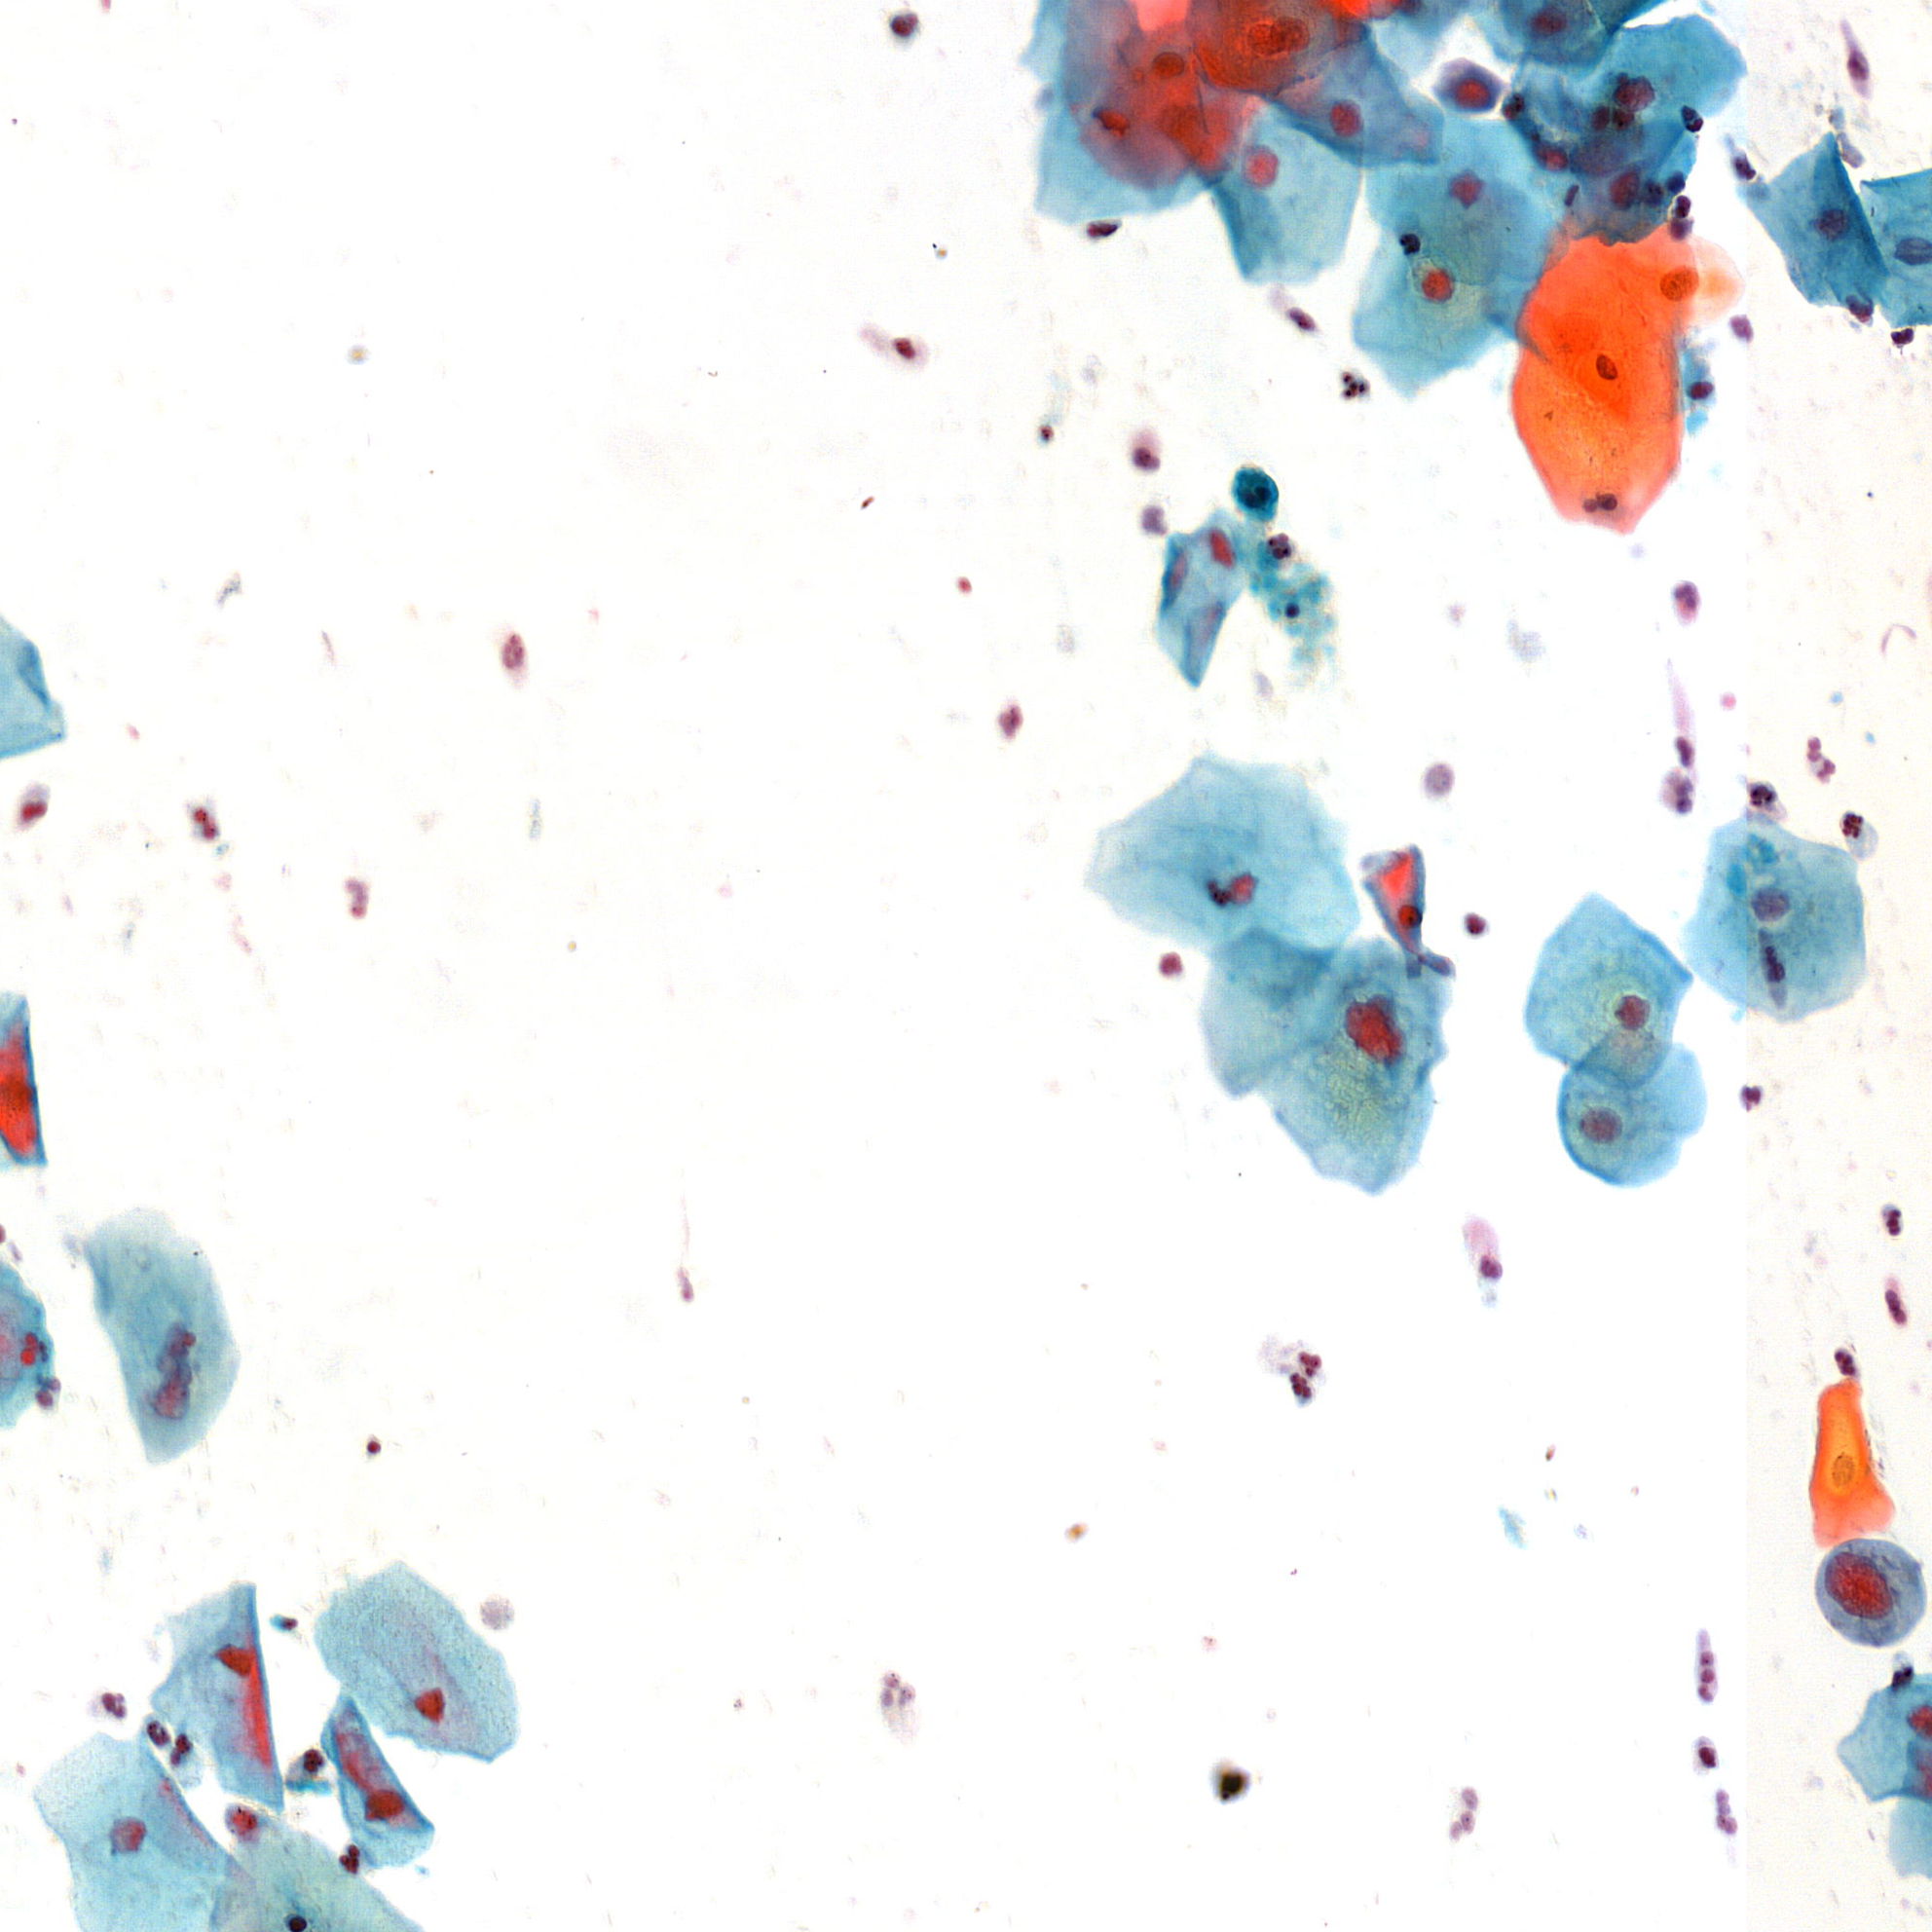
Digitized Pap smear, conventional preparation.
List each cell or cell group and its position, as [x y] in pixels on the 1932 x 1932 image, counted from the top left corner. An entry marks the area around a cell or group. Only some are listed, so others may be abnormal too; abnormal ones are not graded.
Normal, NILM at [1826 254]
Normal, NILM at [1764 917]
Normal, NILM at [1610 1041]
Abnormal cells (epithelial cell abnormality) at [1869 1517]
Normal, NILM at [417 1662]
Normal, NILM at [219 1691]